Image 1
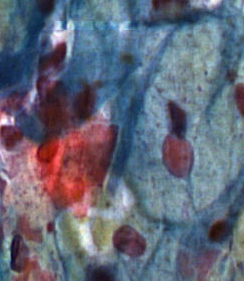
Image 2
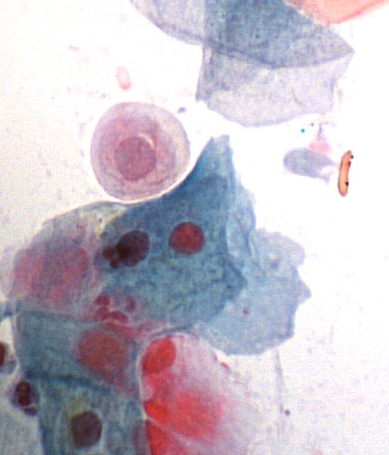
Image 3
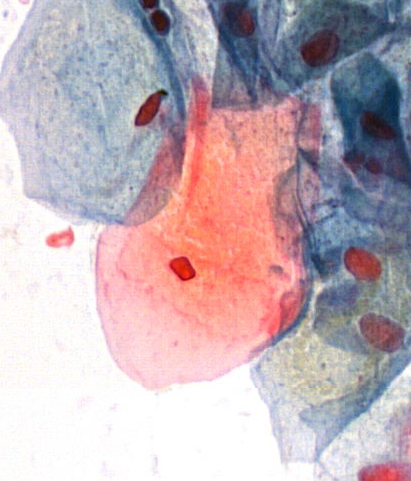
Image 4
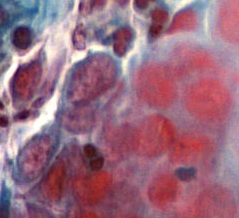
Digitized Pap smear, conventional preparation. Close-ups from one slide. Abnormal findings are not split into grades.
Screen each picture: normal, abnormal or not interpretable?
Image 1: negative for intraepithelial lesion or malignancy (NILM)
Image 2: negative for intraepithelial lesion or malignancy (NILM)
Image 3: negative for intraepithelial lesion or malignancy (NILM)
Image 4: abnormal cells (epithelial cell abnormality)